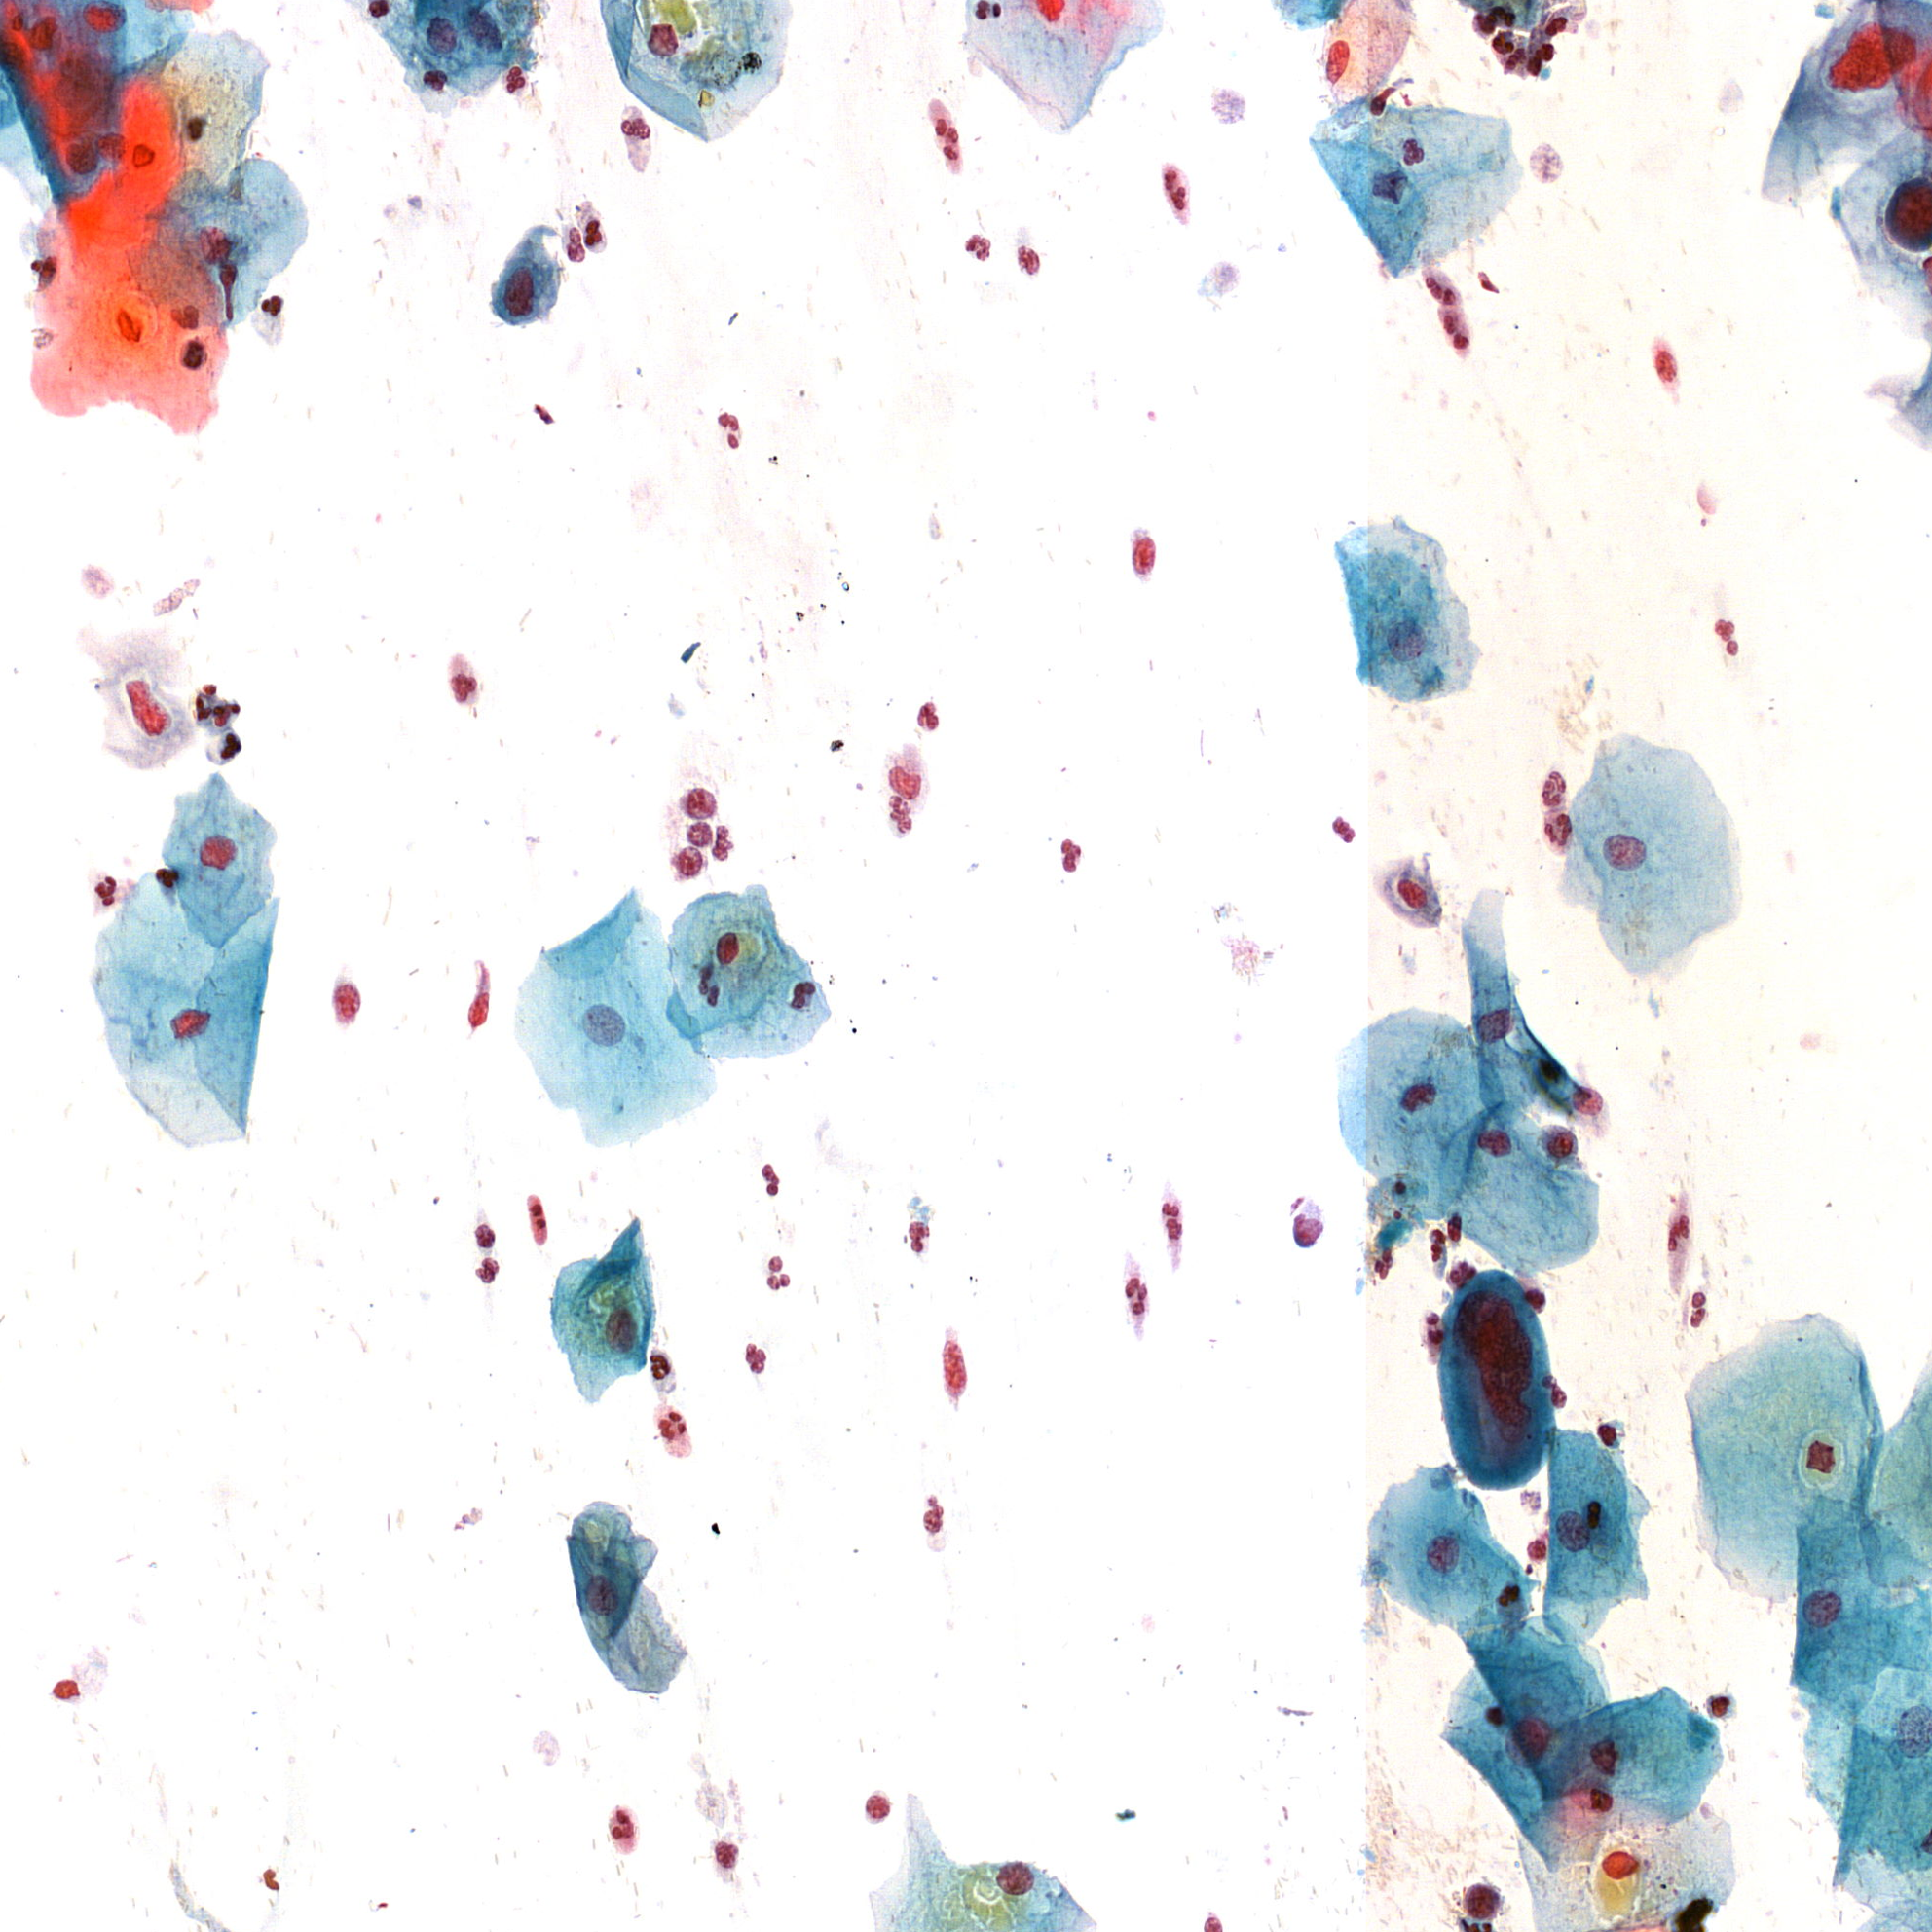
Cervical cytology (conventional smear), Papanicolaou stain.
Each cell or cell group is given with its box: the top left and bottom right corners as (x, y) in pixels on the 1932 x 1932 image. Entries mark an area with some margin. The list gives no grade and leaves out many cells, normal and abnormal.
Epithelial cell abnormality: (1246, 920), (1679, 1368)
No epithelial abnormality (NILM): (1189, 0), (1524, 155); (0, 0), (337, 520); (1252, 431), (1555, 790); (1483, 647), (1814, 1049); (457, 1155), (745, 1473)